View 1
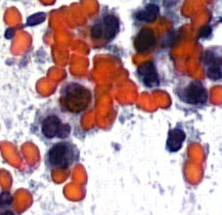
Digitized Pap smear, conventional preparation.
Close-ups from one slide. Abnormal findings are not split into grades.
Not interpretable.
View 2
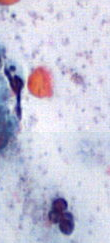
Classified as not interpretable.
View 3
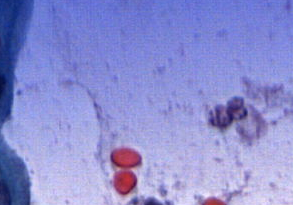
Seen here: not interpretable.
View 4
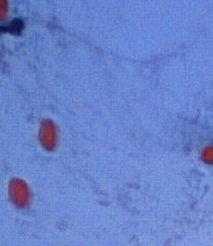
Classified as not interpretable.
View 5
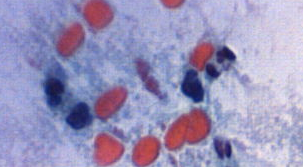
Classified as not interpretable.
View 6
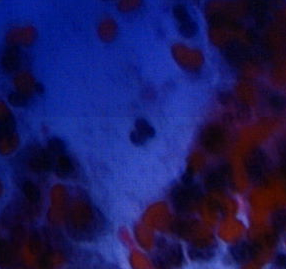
Seen here: not interpretable.